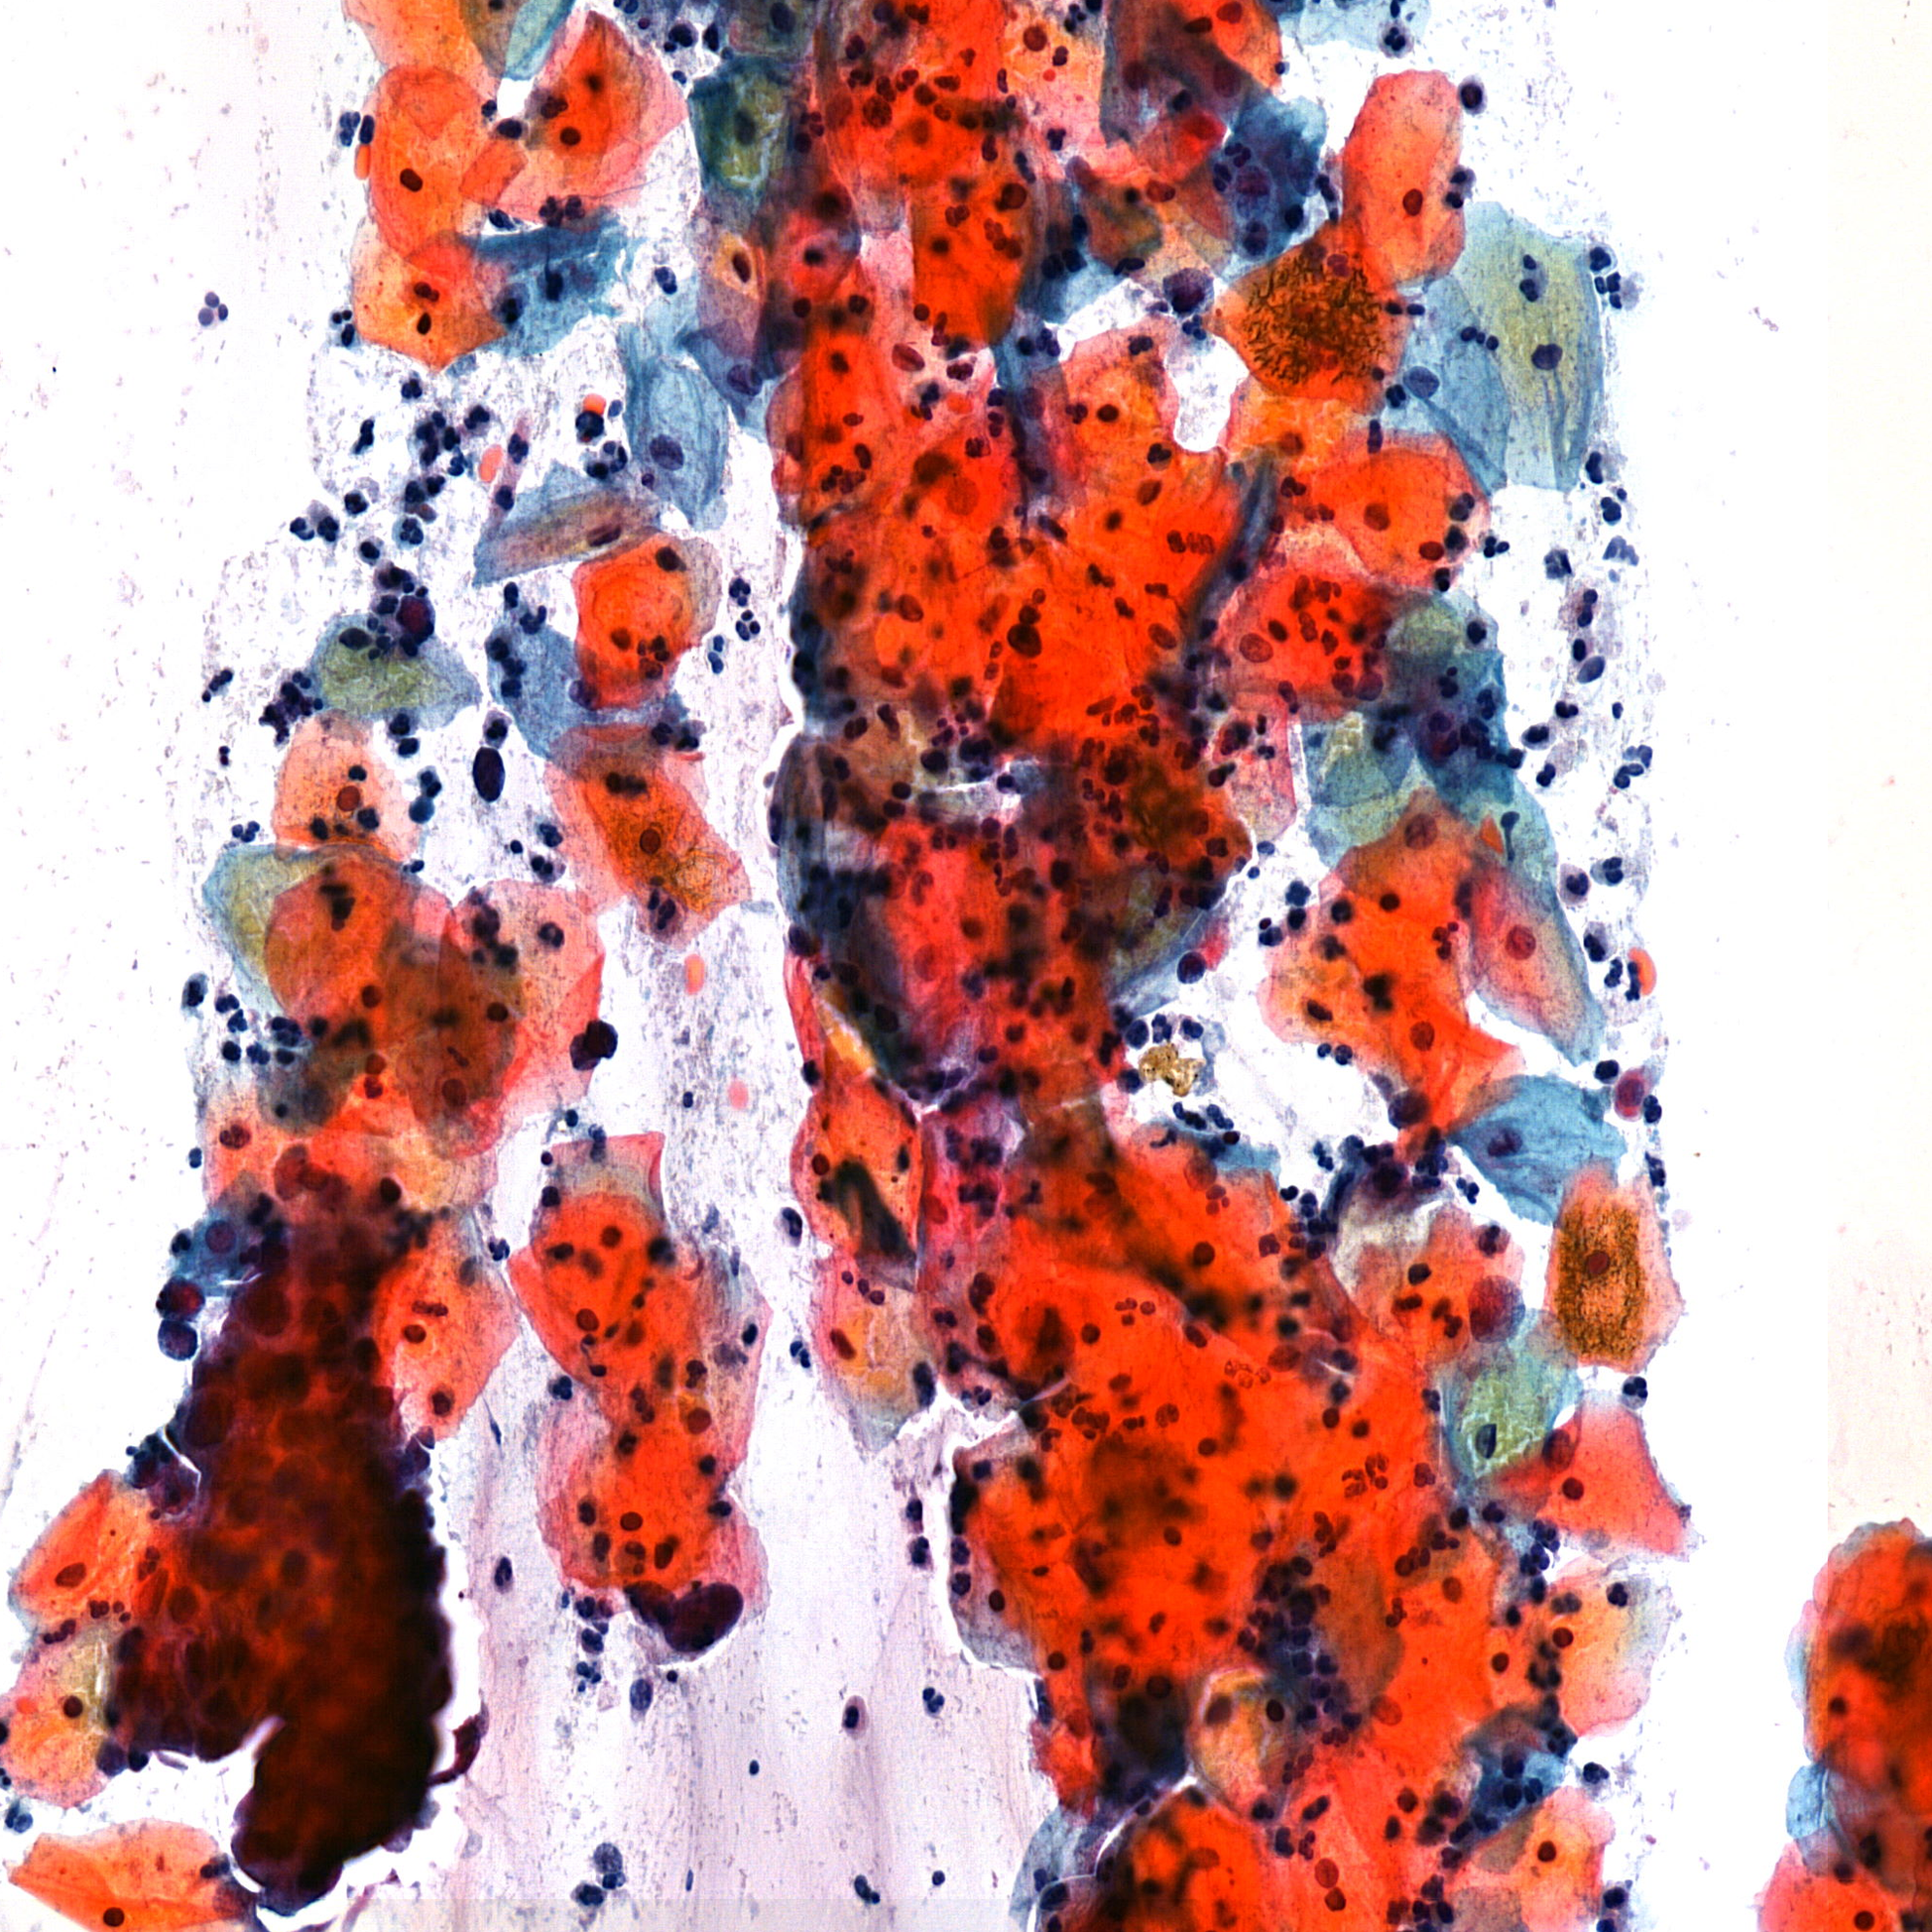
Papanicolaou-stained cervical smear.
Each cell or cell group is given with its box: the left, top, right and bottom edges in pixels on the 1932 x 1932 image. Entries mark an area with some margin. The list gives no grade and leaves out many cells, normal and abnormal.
Normal, NILM: left=373, top=0, right=663, bottom=162; left=735, top=1179, right=1067, bottom=1518
Not suitable for evaluation: left=410, top=533, right=778, bottom=885; left=686, top=597, right=1010, bottom=965